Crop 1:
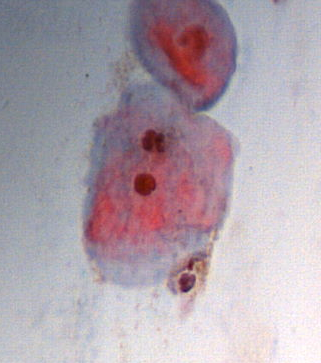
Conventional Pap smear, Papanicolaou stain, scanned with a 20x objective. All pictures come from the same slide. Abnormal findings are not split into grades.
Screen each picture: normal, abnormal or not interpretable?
Classified as normal, NILM.
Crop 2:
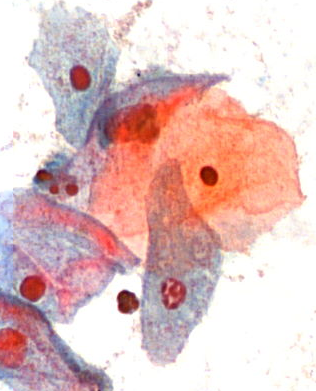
Read as abnormal epithelial cells.
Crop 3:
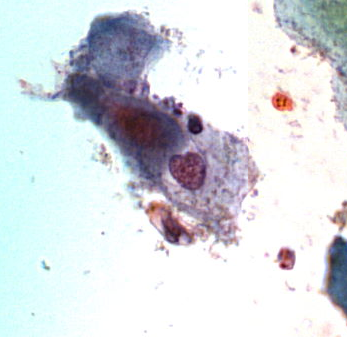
Seen here: abnormal epithelial cells.
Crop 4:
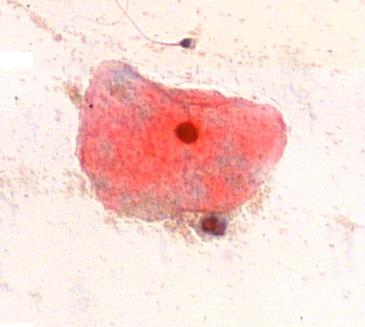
Seen here: normal, NILM.